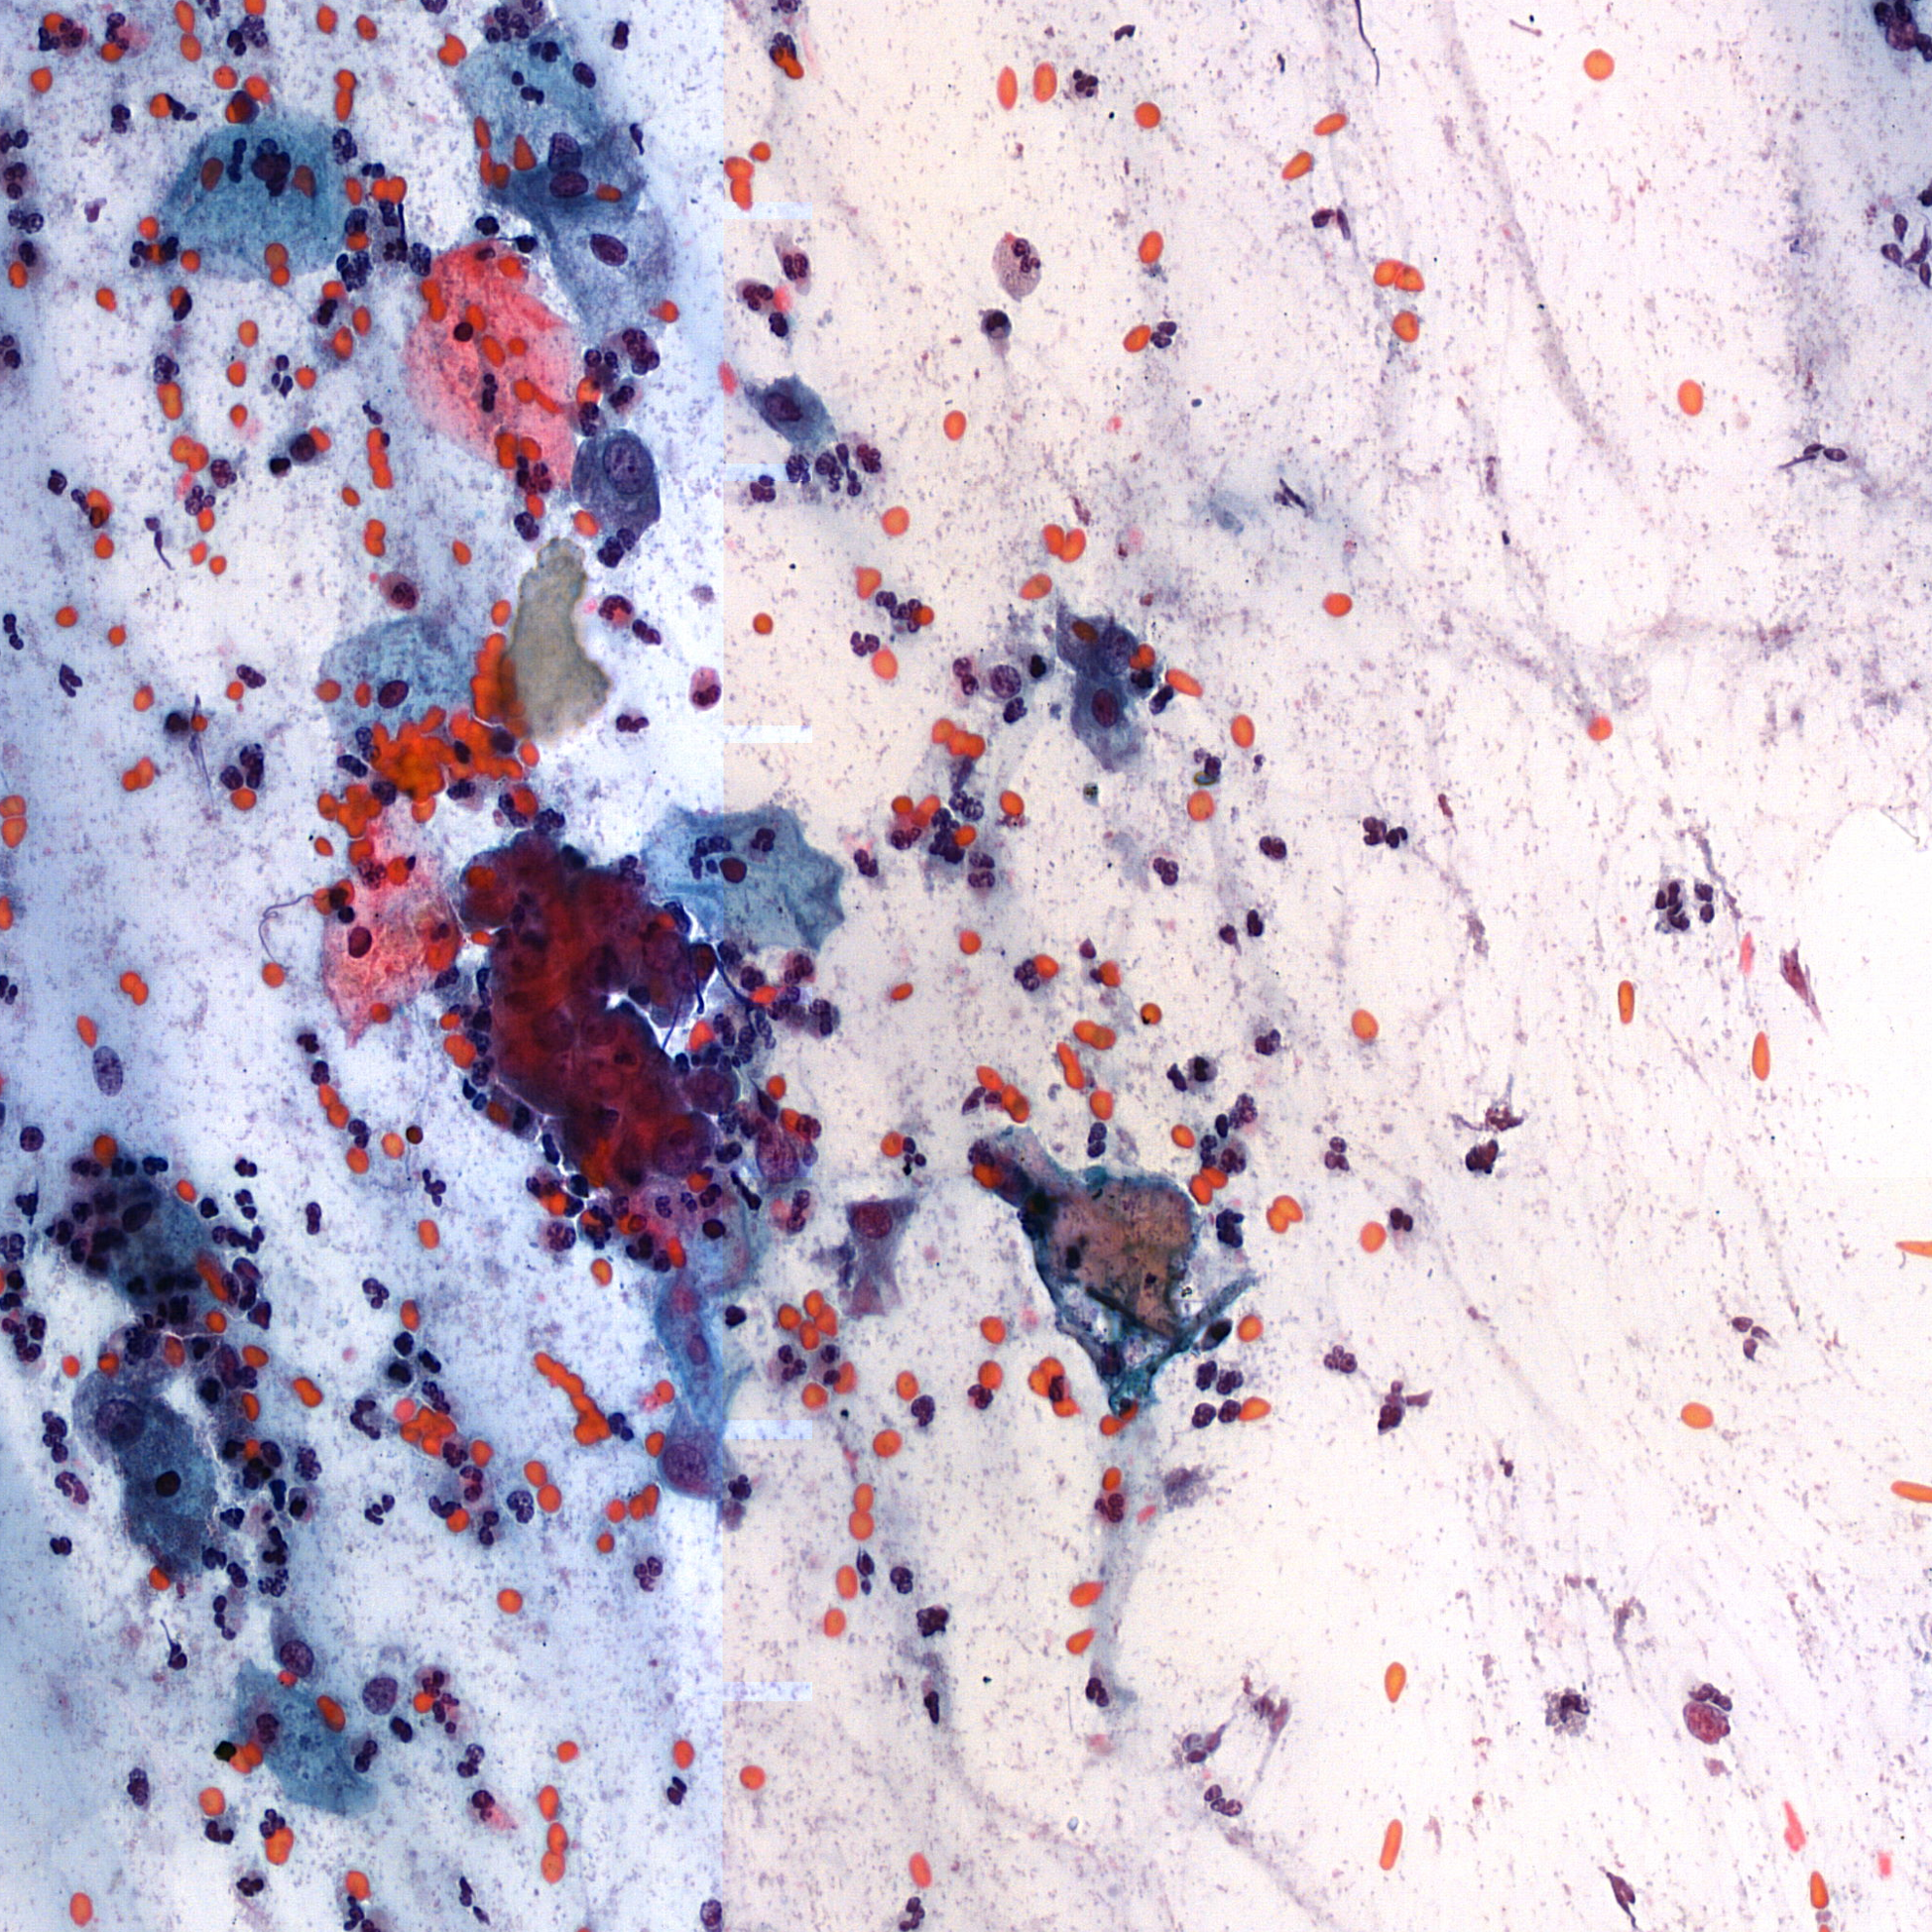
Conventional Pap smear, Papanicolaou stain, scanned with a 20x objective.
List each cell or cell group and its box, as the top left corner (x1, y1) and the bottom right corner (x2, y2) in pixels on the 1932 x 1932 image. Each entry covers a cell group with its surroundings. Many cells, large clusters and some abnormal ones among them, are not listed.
1. Unsuitable for assessment: x1=349, y1=1159, x2=584, y2=1413
2. Unsuitable for assessment: x1=263, y1=1303, x2=477, y2=1515
3. Unsuitable for assessment: x1=366, y1=1384, x2=631, y2=1590
4. Unsuitable for assessment: x1=428, y1=1492, x2=766, y2=1829